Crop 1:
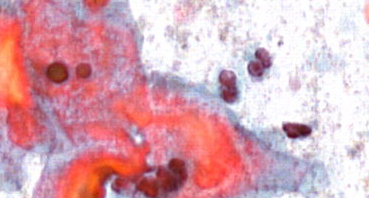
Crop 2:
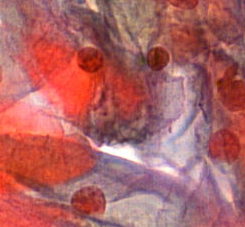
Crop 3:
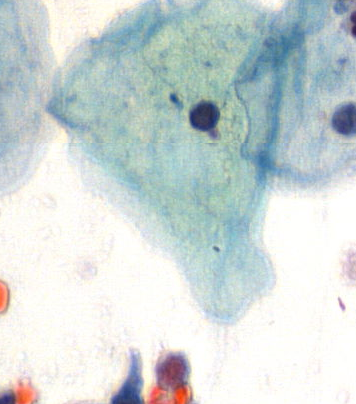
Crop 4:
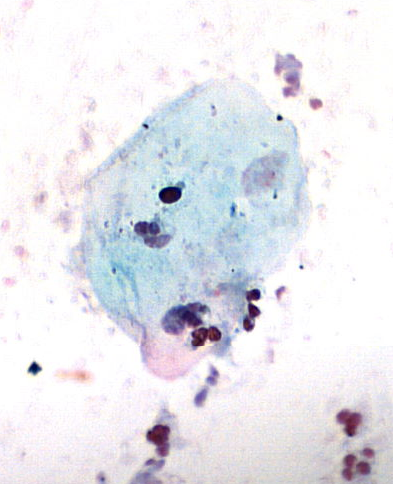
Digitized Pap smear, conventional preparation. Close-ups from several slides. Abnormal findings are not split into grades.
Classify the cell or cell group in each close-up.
Crop 1: normal cells (NILM)
Crop 2: normal cells (NILM)
Crop 3: normal cells (NILM)
Crop 4: normal cells (NILM)